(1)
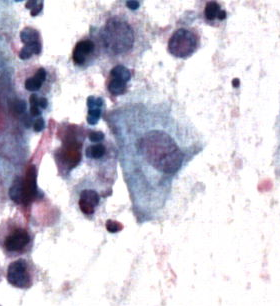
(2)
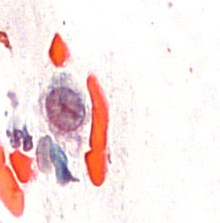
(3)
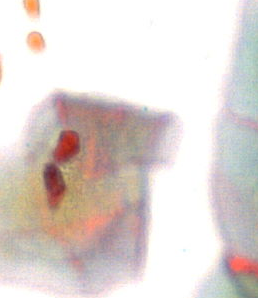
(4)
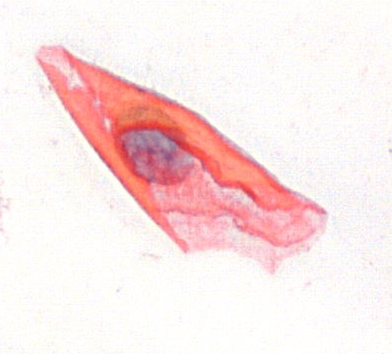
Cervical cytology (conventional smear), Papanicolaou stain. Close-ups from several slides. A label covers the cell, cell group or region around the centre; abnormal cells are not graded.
Image 1: not interpretable
Image 2: not interpretable
Image 3: normal, NILM
Image 4: abnormal cells (epithelial cell abnormality)